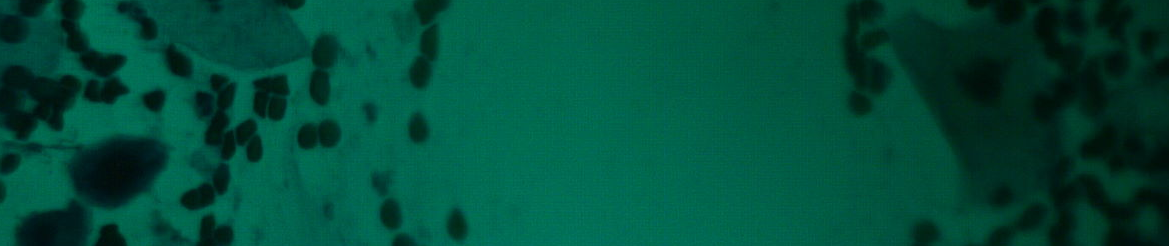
Cervical cytology (conventional smear), Papanicolaou stain.
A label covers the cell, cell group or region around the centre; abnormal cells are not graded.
{"screening_result": "not interpretable"}